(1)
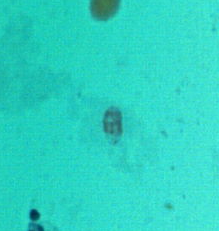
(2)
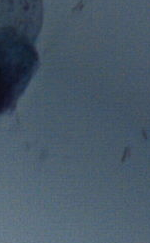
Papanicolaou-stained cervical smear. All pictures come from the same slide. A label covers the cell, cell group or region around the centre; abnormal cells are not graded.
Image 1: unsuitable for assessment
Image 2: unsuitable for assessment